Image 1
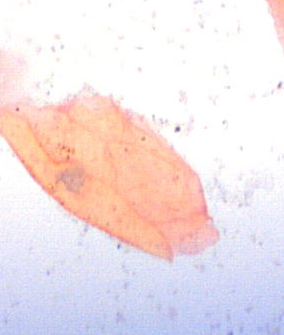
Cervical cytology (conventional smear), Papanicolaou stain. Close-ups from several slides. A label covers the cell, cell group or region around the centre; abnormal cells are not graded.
Read as not interpretable.
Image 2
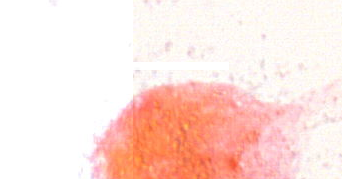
Seen here: not interpretable.
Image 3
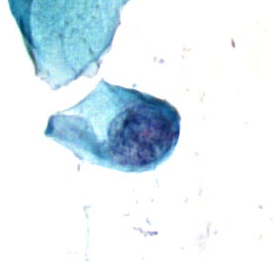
Interpretation: abnormal cells (epithelial cell abnormality).
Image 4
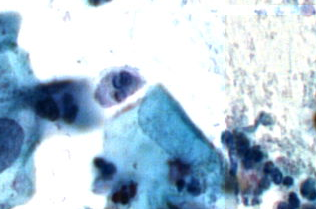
Classified as normal, NILM.
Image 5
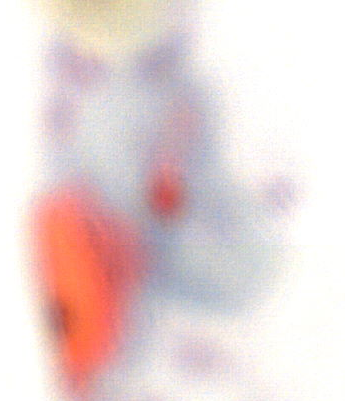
Classified as not interpretable.
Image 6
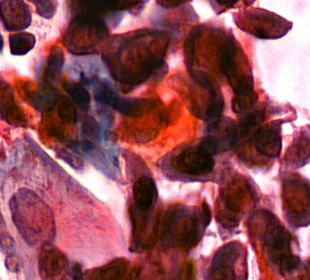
Interpretation: abnormal cells (epithelial cell abnormality).
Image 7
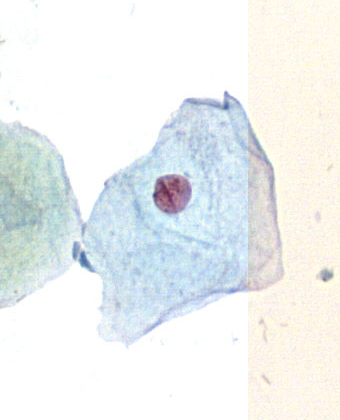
Classified as normal, NILM.
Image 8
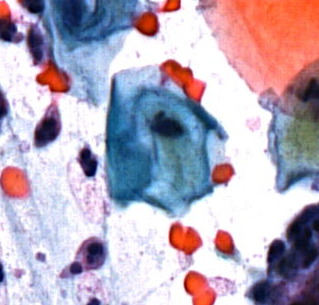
Interpretation: normal, NILM.